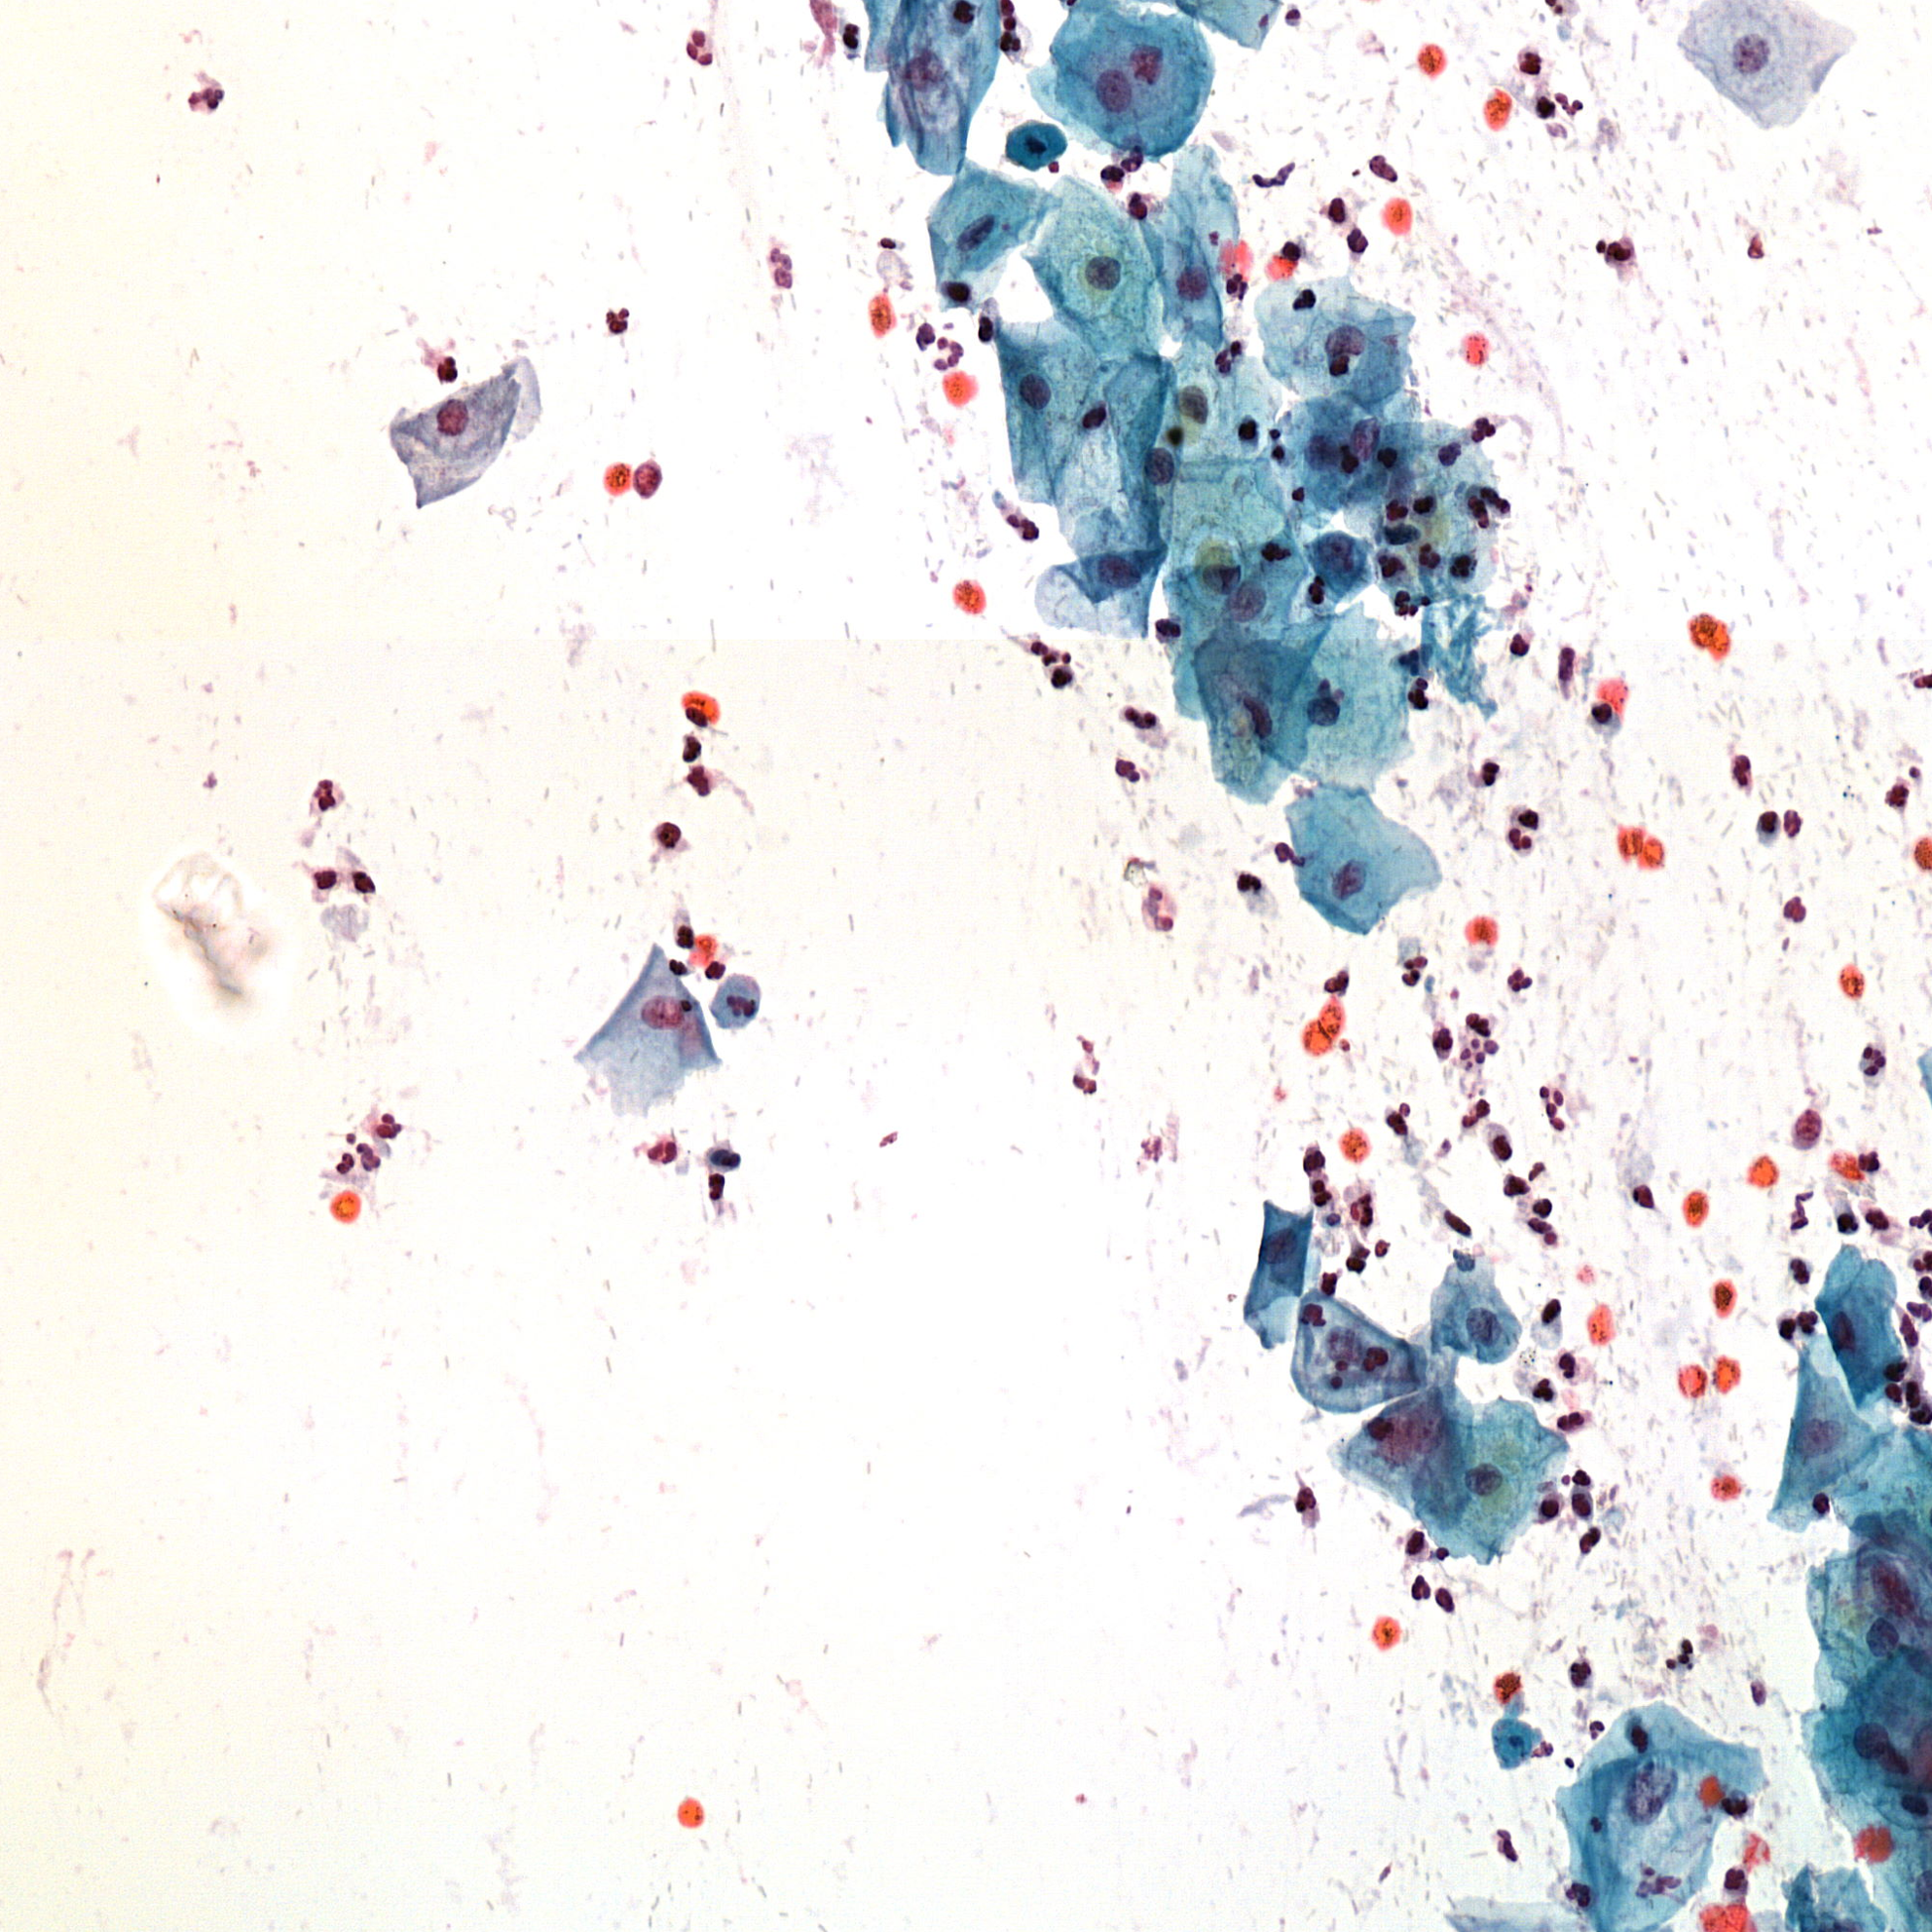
Digitized Pap smear, conventional preparation.
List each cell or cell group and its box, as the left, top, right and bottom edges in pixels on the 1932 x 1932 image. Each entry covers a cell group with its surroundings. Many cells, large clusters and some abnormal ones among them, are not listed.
Abnormal cells (epithelial cell abnormality) at left=1687, top=1165, right=1932, bottom=1932